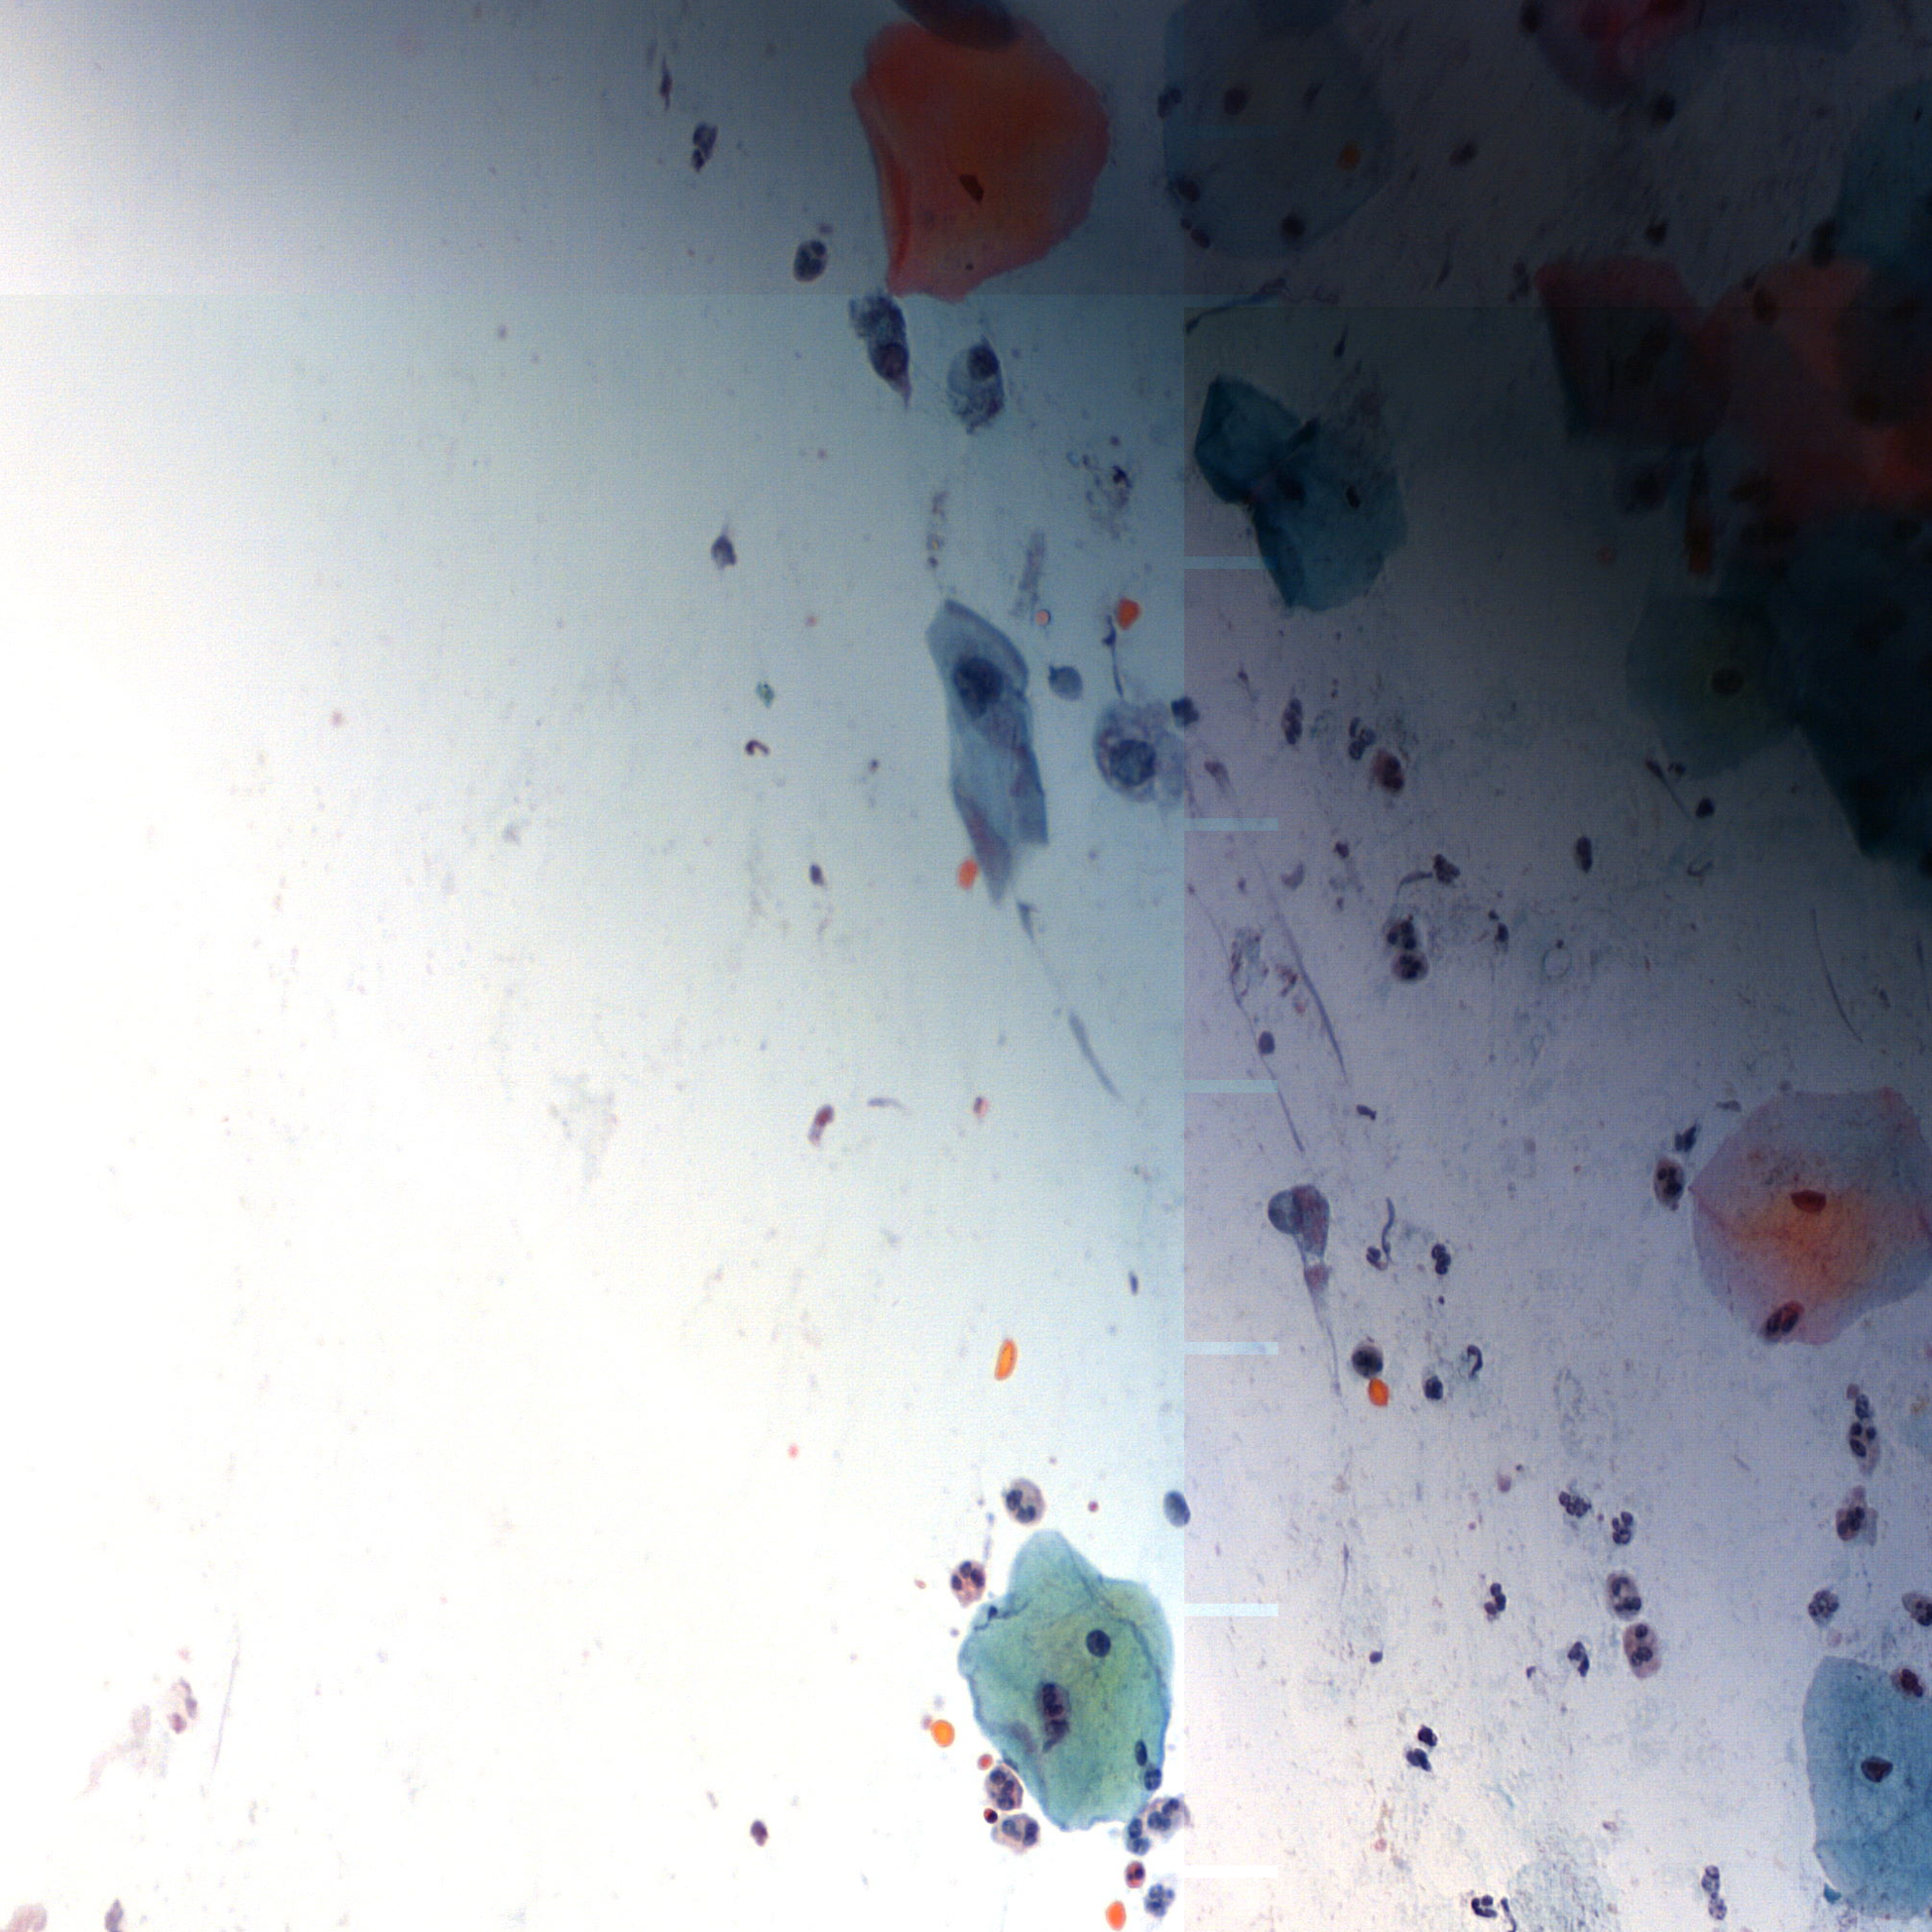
Papanicolaou-stained cervical smear.
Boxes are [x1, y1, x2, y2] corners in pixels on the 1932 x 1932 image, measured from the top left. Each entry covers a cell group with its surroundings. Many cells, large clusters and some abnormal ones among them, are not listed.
Epithelial cell abnormality: [850, 528, 1141, 938]
Normal cells (NILM): [869, 1445, 1258, 1919]